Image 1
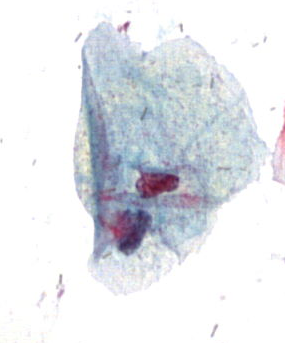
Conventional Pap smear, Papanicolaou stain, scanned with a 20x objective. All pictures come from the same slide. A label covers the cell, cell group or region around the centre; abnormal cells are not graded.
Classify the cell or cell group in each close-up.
Normal, NILM.
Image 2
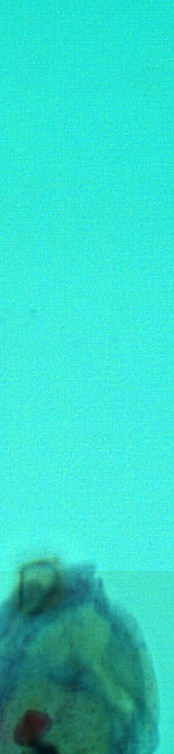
Not suitable for evaluation.
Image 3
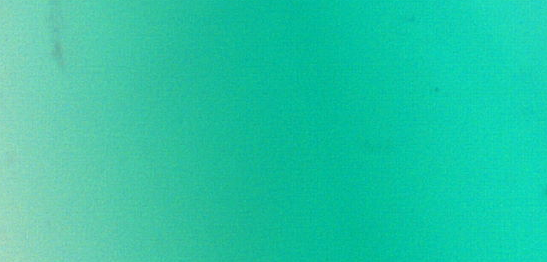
Seen here: not suitable for evaluation.
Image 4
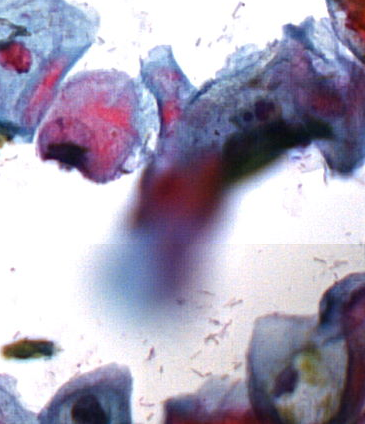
Interpretation: not suitable for evaluation.
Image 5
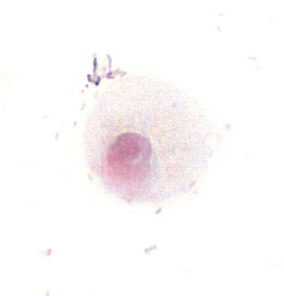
Read as not suitable for evaluation.
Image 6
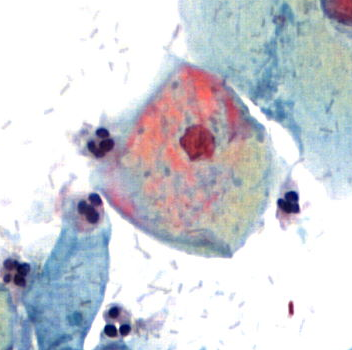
Seen here: normal, NILM.